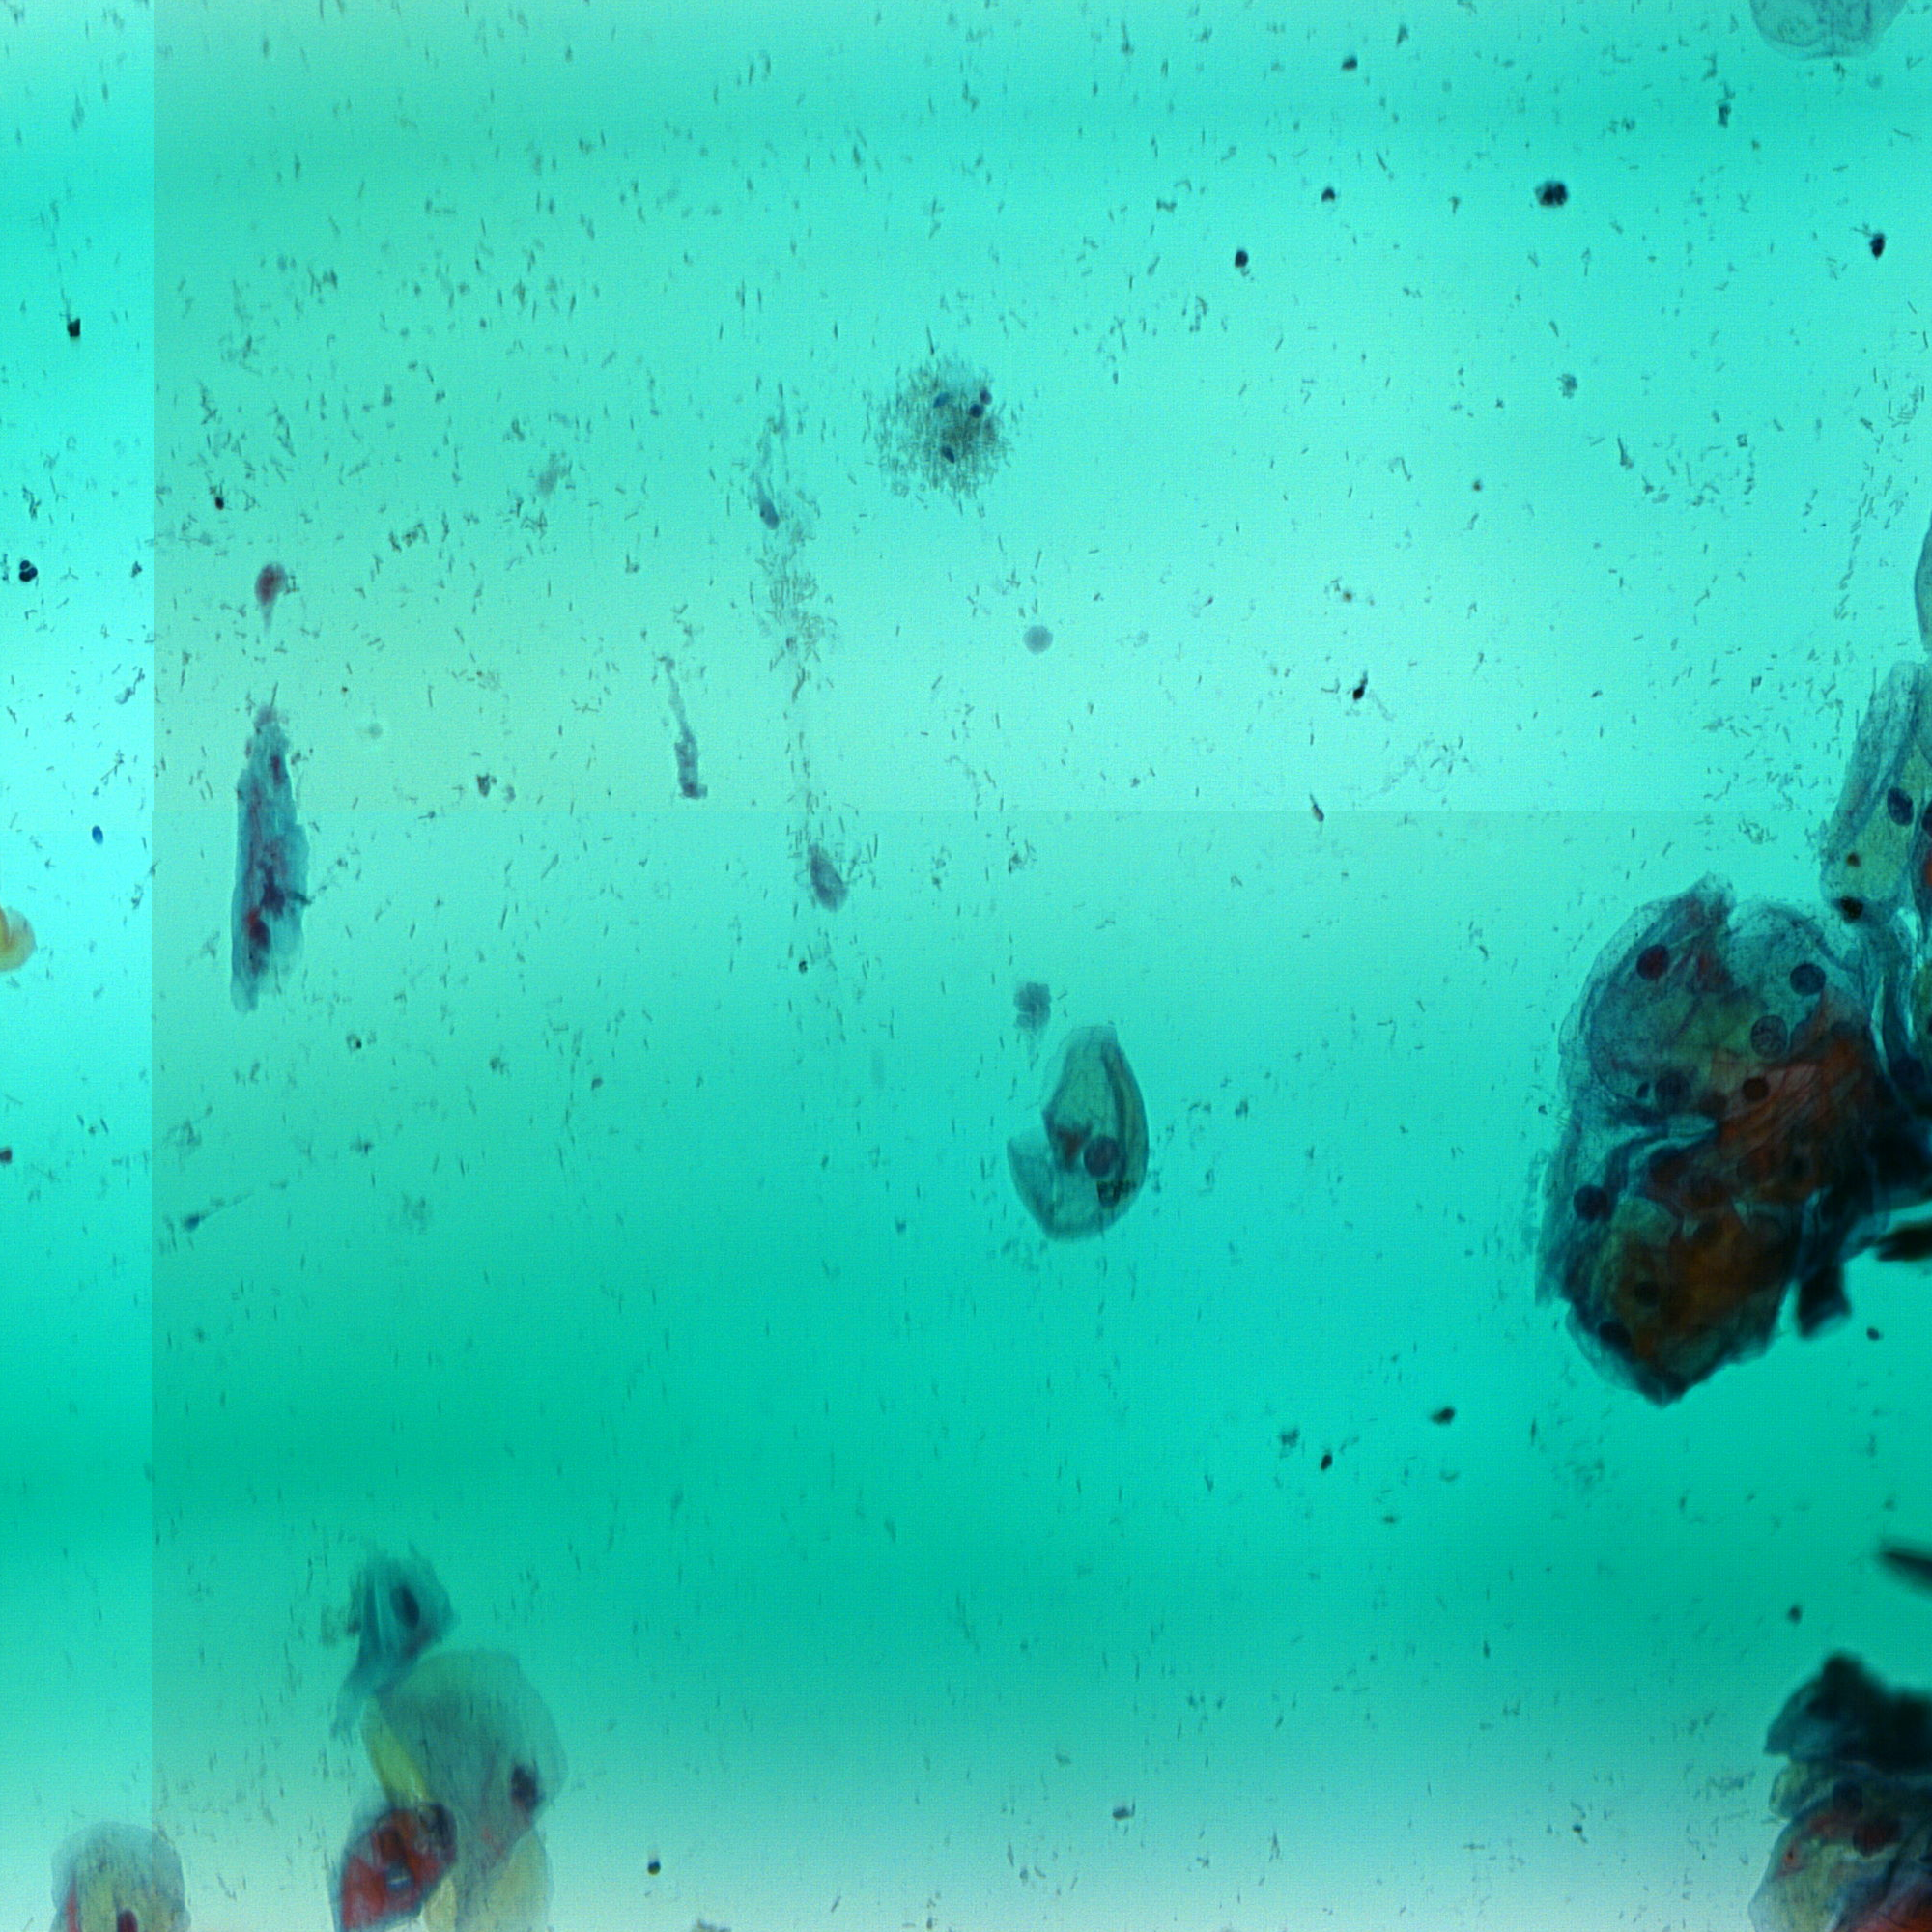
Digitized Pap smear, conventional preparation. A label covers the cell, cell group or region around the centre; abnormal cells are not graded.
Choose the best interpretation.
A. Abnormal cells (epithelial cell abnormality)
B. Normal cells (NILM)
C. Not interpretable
C. Not interpretable